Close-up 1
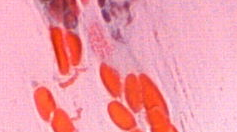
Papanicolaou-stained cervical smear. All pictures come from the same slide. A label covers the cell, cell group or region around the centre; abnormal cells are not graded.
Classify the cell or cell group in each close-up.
Classified as unsuitable for assessment.
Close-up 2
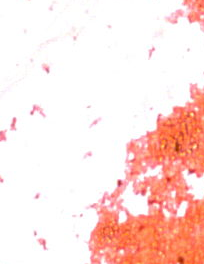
Unsuitable for assessment.
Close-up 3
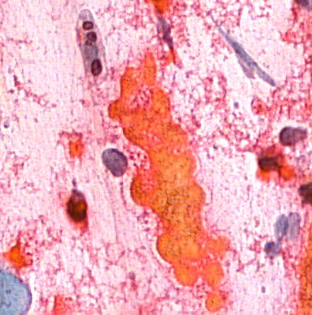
Classified as unsuitable for assessment.
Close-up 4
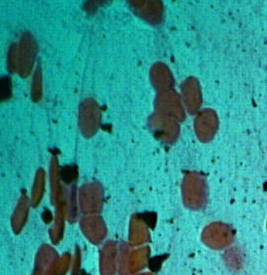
Unsuitable for assessment.
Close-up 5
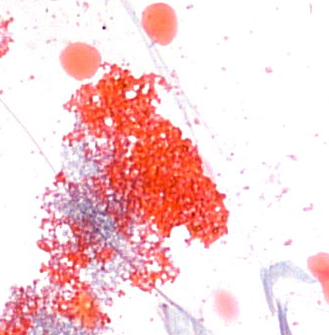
Classified as unsuitable for assessment.
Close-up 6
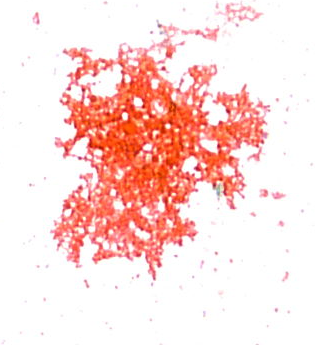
Read as unsuitable for assessment.
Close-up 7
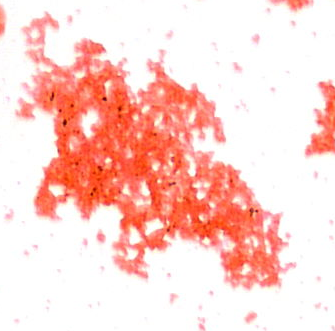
Unsuitable for assessment.
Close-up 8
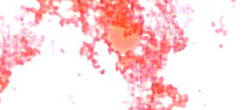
Unsuitable for assessment.